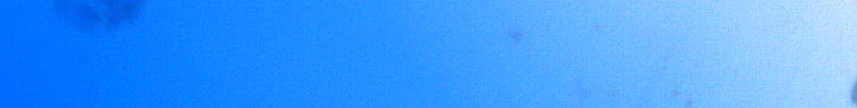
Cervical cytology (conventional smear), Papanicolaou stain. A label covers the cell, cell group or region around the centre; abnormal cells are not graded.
Classified as unsuitable for assessment.